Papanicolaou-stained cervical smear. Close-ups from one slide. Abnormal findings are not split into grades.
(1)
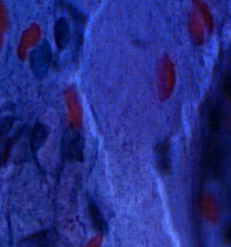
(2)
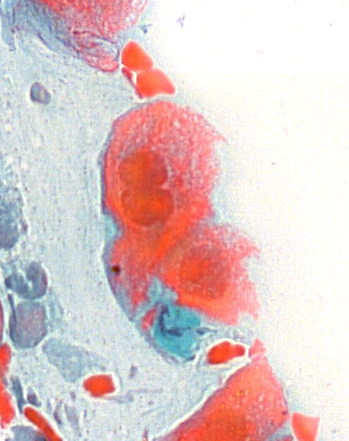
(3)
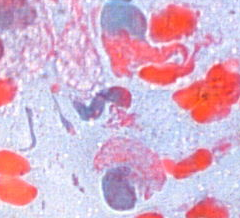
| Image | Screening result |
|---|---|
| 1 | unsuitable for assessment |
| 2 | normal, NILM |
| 3 | unsuitable for assessment |